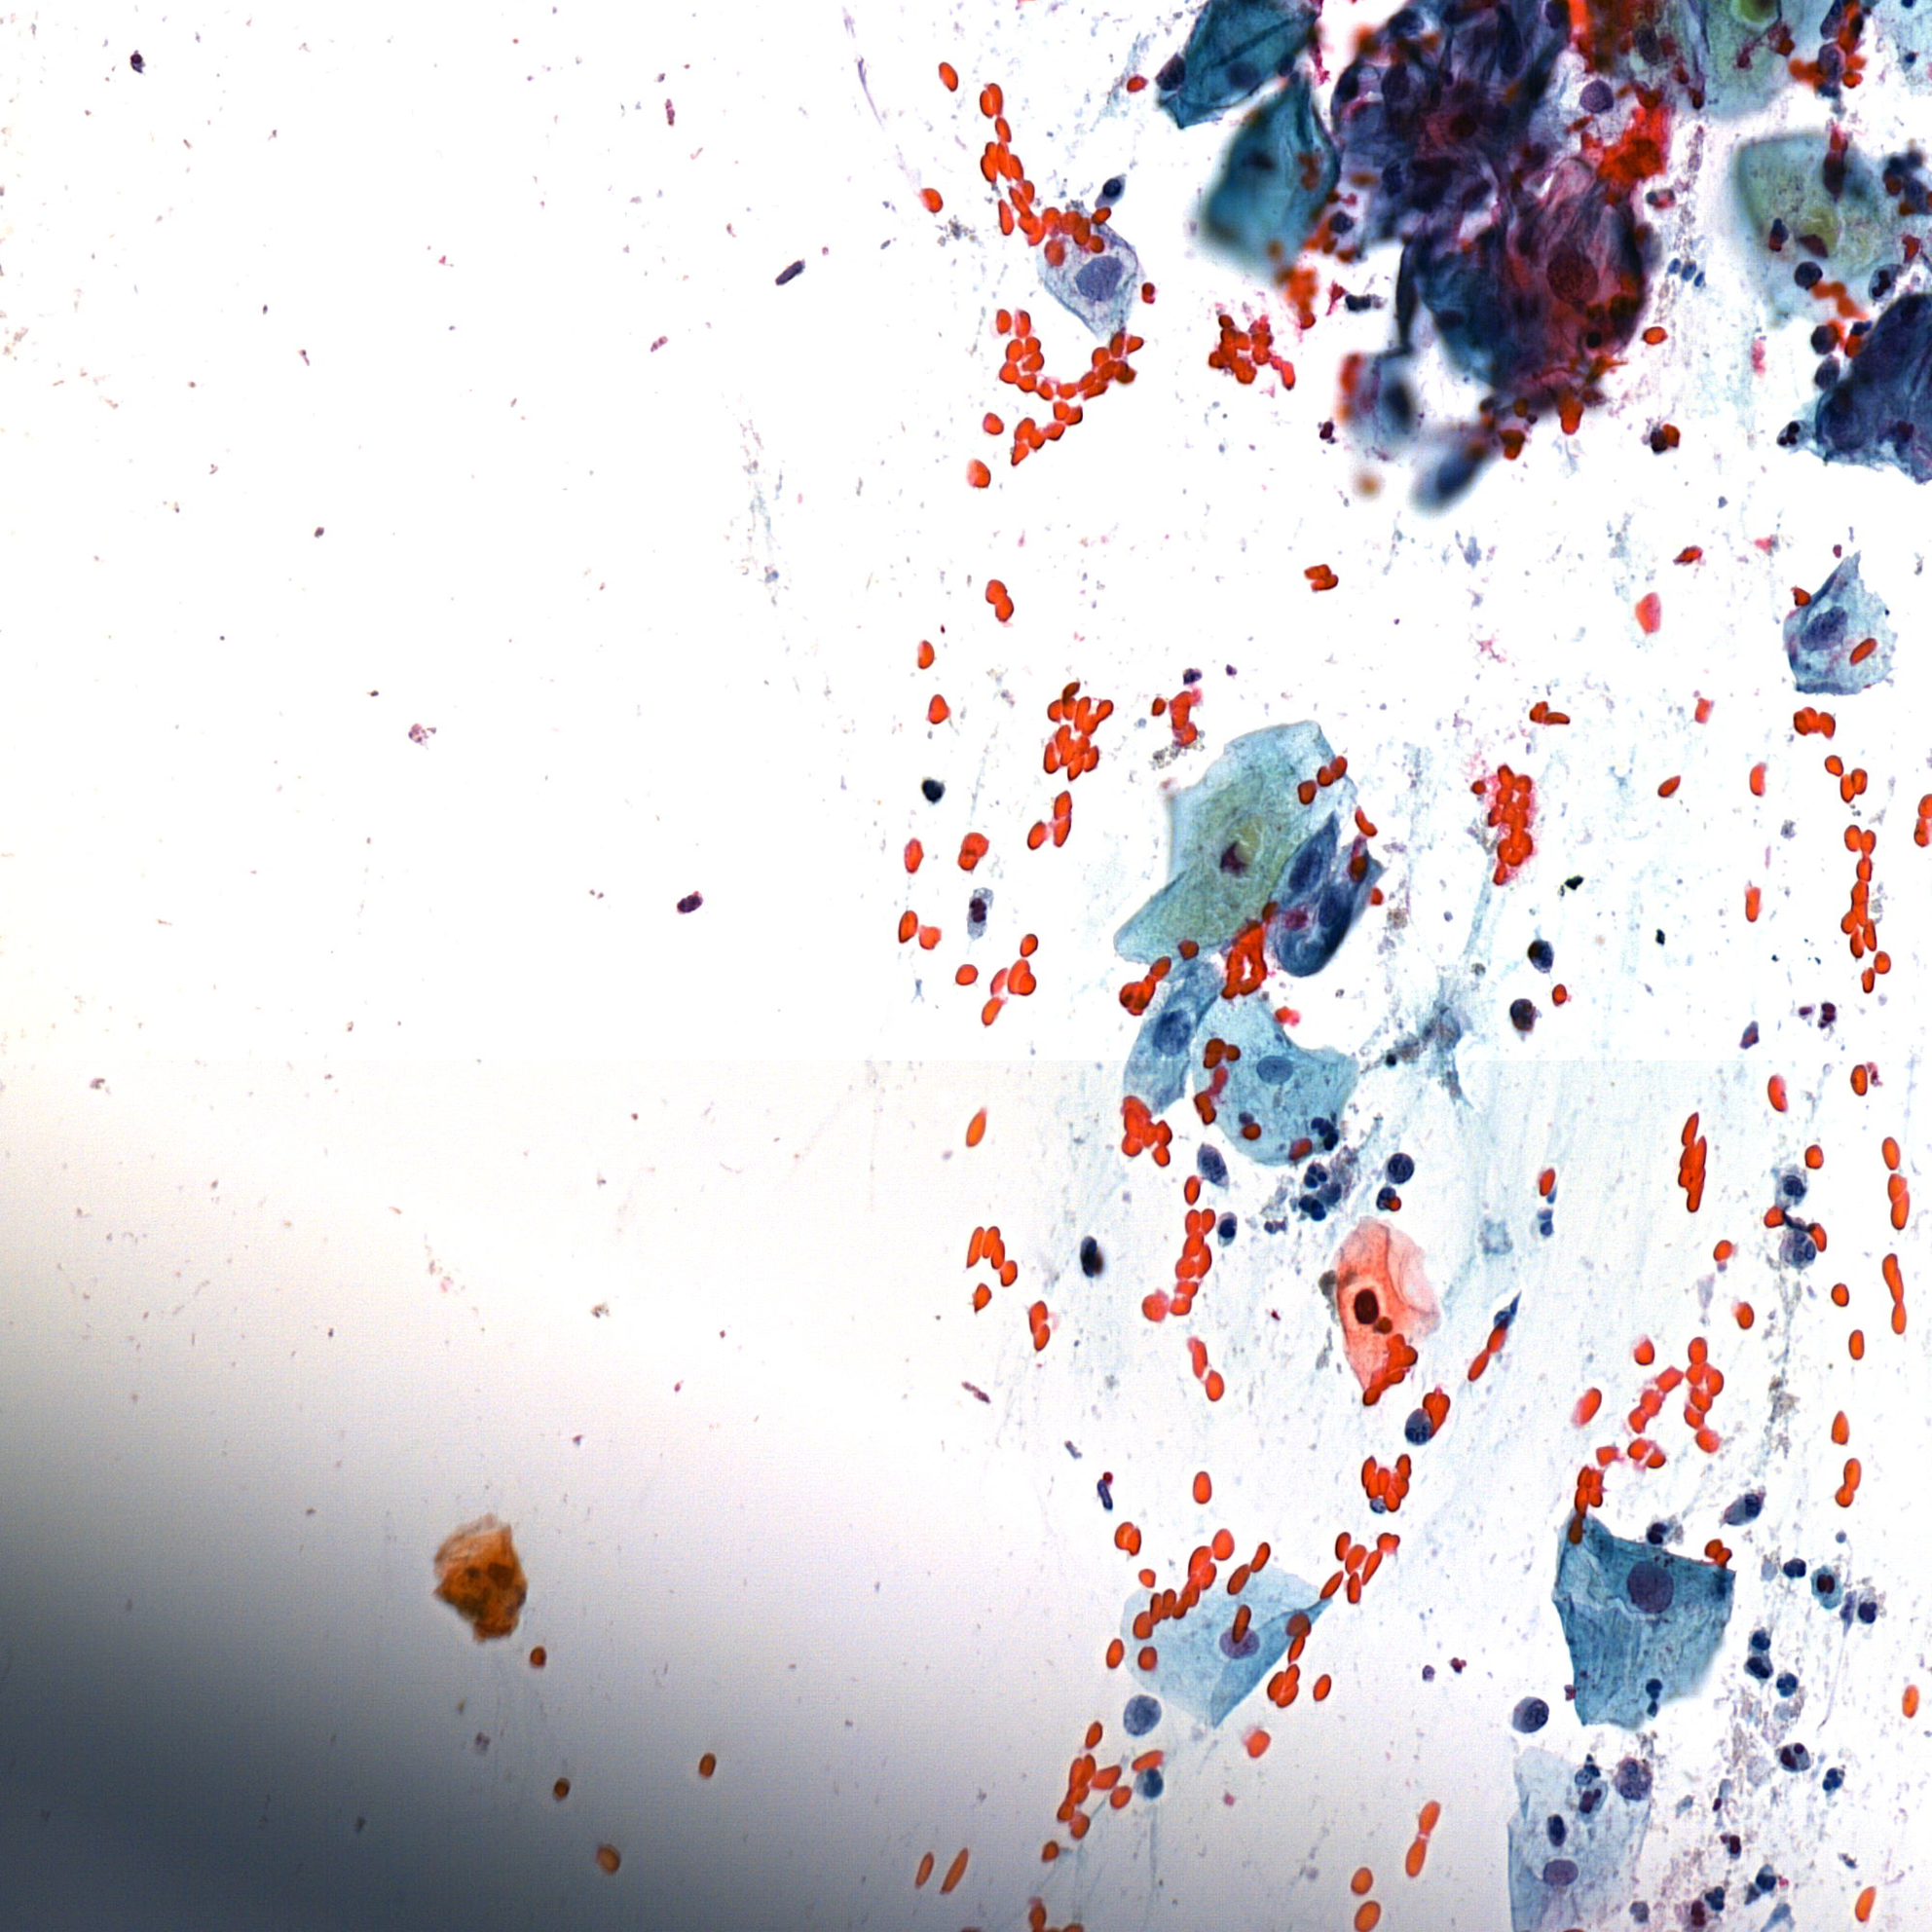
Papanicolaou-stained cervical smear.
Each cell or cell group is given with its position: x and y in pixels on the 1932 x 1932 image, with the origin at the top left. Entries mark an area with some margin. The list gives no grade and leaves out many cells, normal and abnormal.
1. Abnormal epithelial cells: x=1100, y=287
2. Abnormal epithelial cells: x=1533, y=329
3. Normal cells (NILM): x=1877, y=375
4. Abnormal epithelial cells: x=1859, y=635
5. Normal cells (NILM): x=1384, y=1302
6. Normal cells (NILM): x=1643, y=1633
7. Normal cells (NILM): x=1237, y=1650